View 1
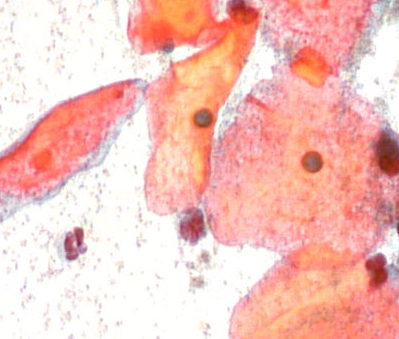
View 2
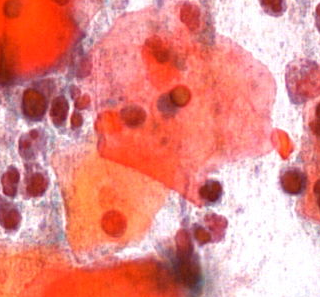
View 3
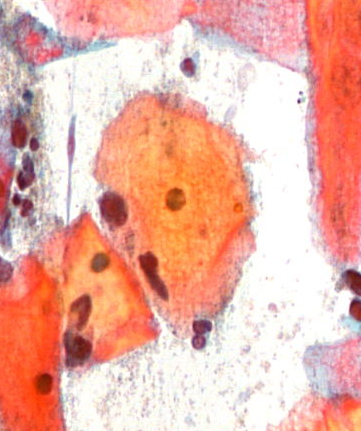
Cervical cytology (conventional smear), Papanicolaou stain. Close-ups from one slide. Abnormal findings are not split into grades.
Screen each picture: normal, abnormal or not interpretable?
View 1: negative for intraepithelial lesion or malignancy (NILM)
View 2: negative for intraepithelial lesion or malignancy (NILM)
View 3: negative for intraepithelial lesion or malignancy (NILM)